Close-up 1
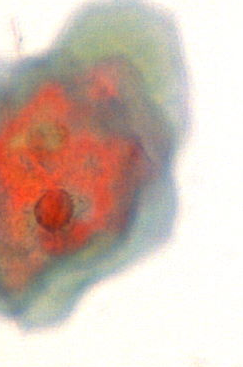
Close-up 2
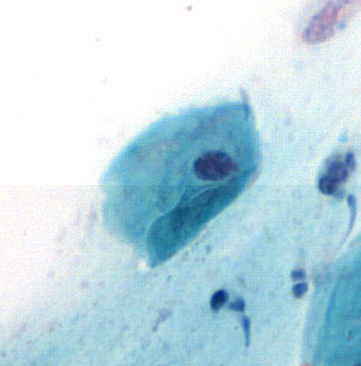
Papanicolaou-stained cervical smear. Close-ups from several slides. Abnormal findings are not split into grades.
Close-up 1: negative for intraepithelial lesion or malignancy (NILM)
Close-up 2: negative for intraepithelial lesion or malignancy (NILM)